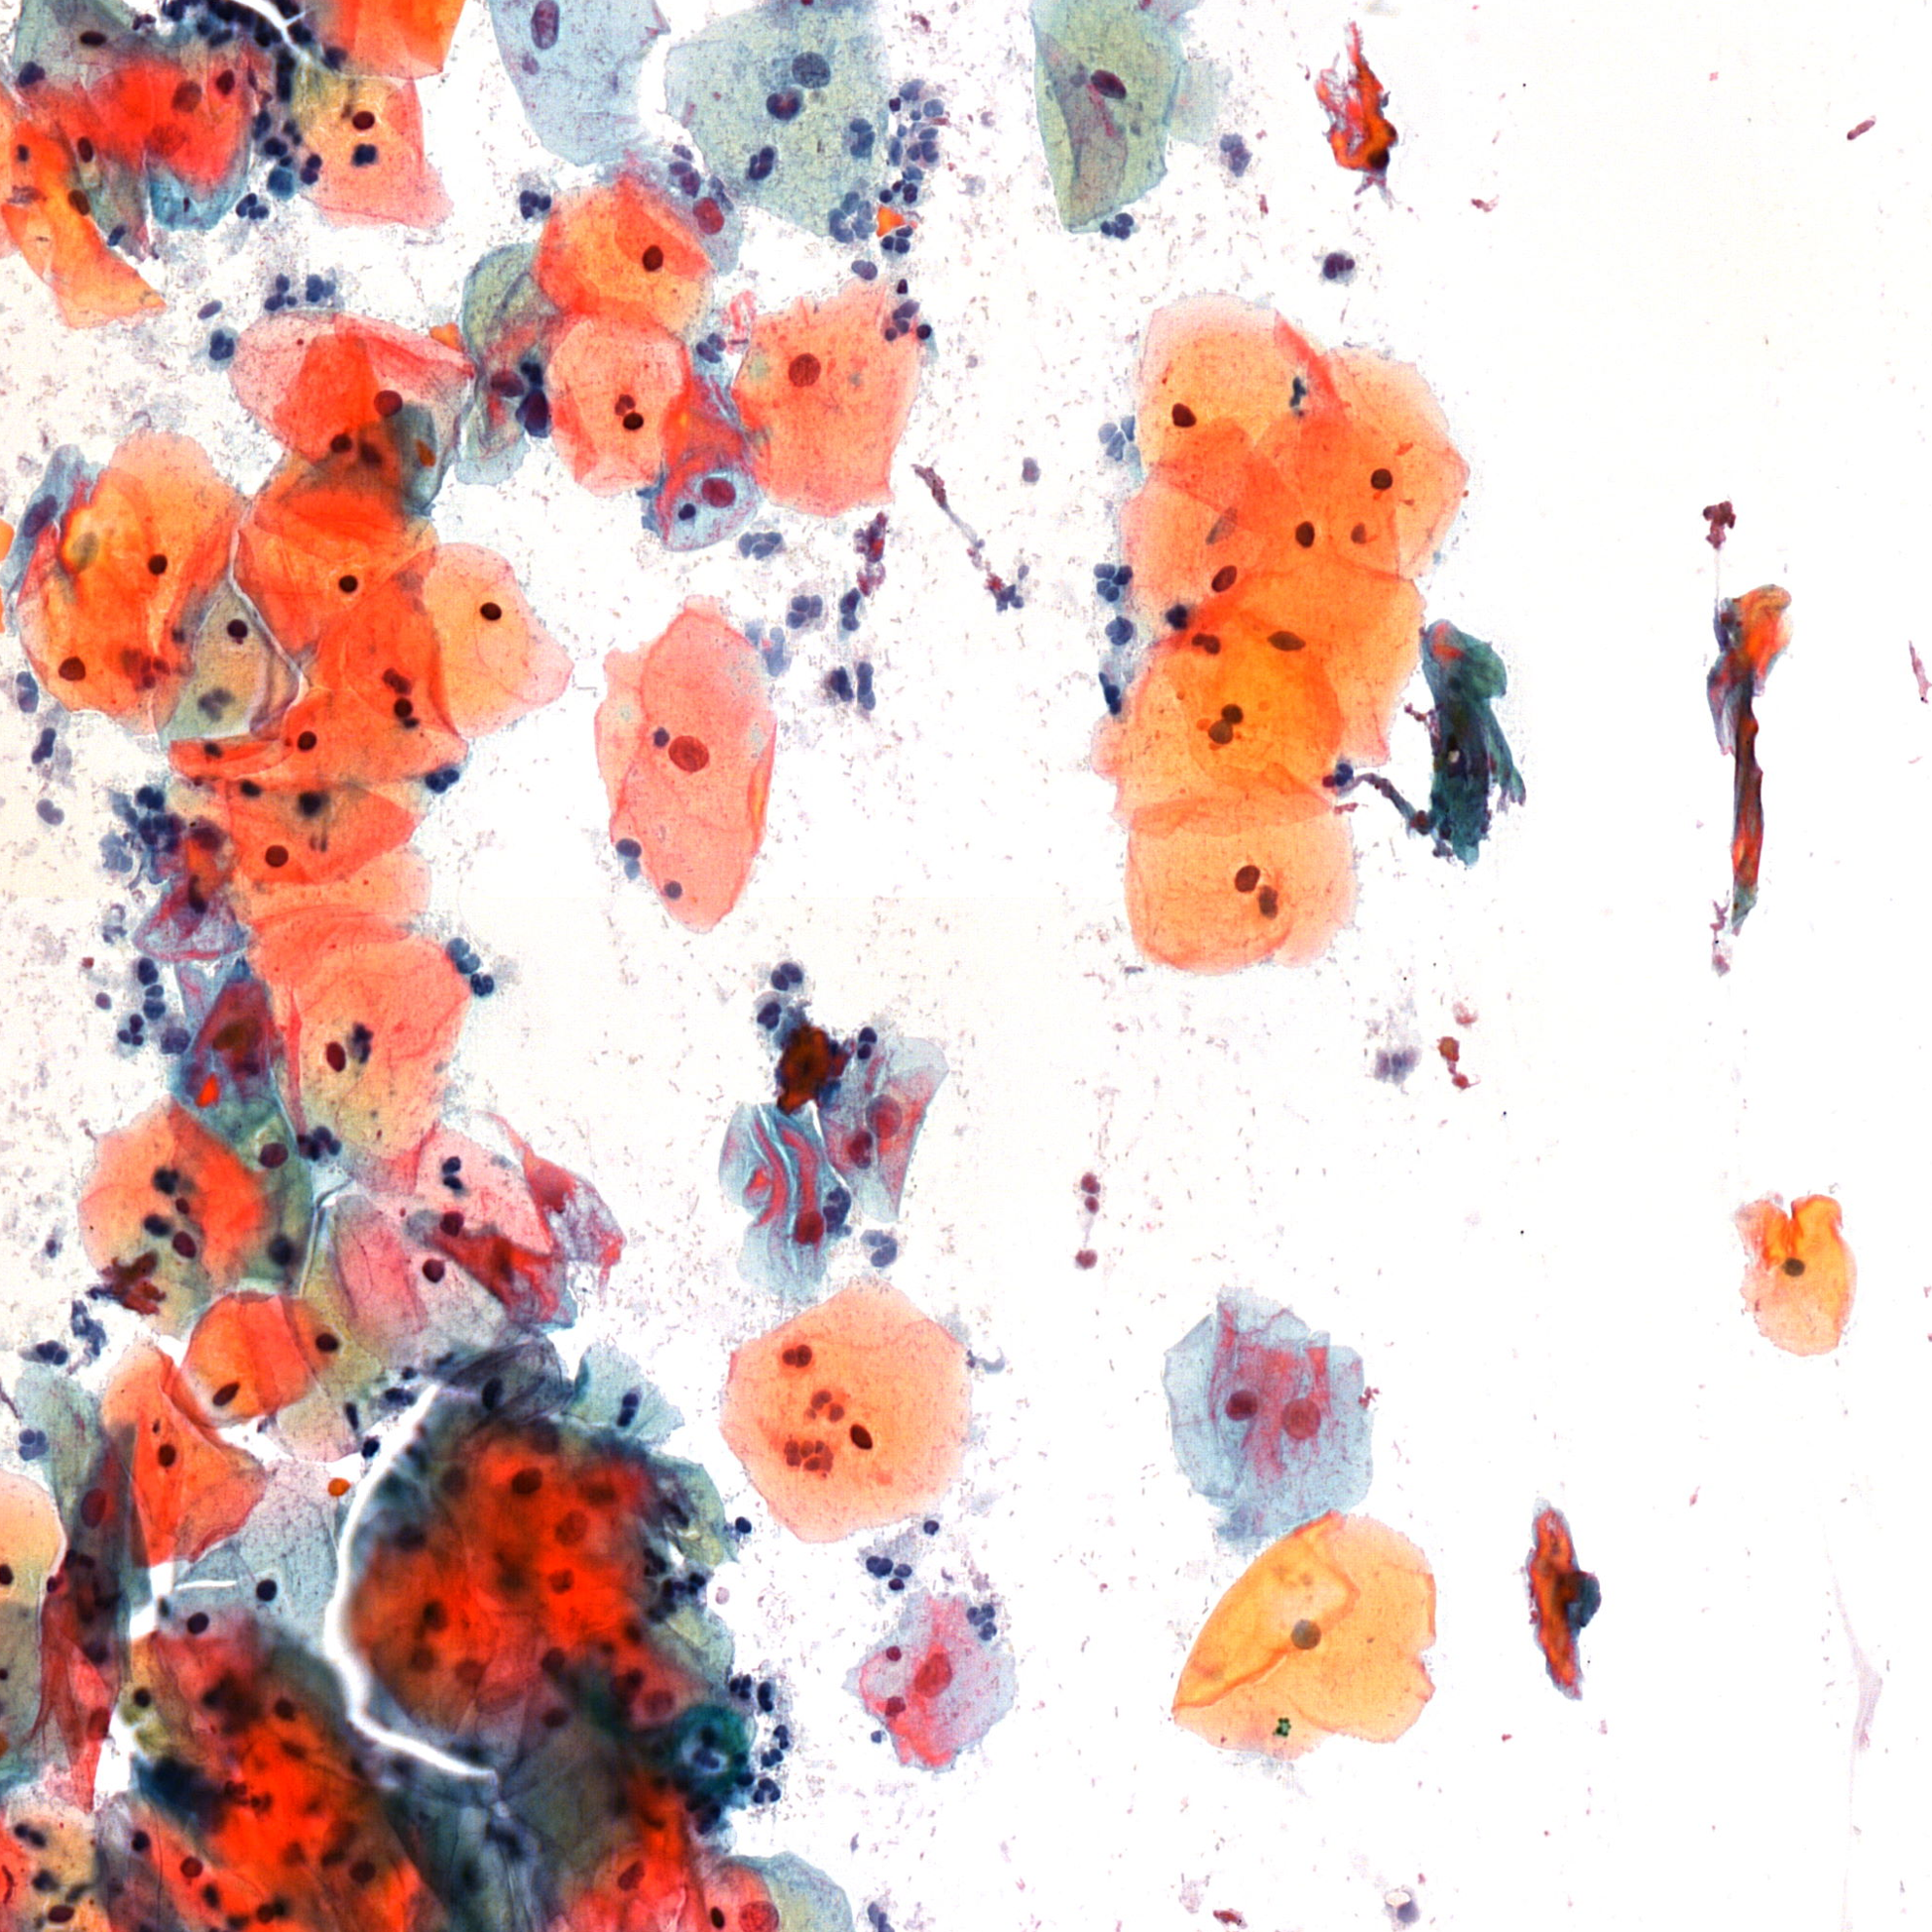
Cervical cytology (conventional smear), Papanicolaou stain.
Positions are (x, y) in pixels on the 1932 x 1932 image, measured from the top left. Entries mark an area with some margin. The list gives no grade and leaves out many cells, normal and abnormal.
Normal, NILM at (81, 45)
Normal, NILM at (573, 87)
Normal, NILM at (1117, 149)
Normal, NILM at (518, 340)
Normal, NILM at (241, 661)
Not interpretable at (1490, 758)
Not interpretable at (173, 1200)
Normal, NILM at (1270, 1419)
Abnormal cells (epithelial cell abnormality) at (933, 1677)